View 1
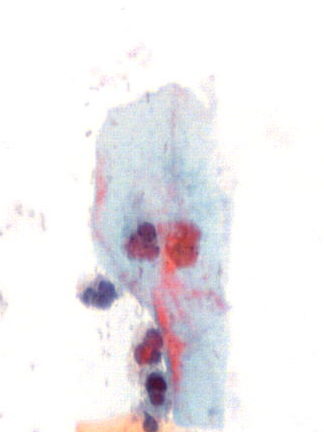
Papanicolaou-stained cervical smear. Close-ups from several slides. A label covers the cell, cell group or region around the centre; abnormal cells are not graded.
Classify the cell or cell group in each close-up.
Read as unsuitable for assessment.
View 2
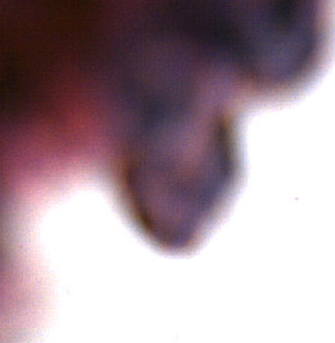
Interpretation: unsuitable for assessment.
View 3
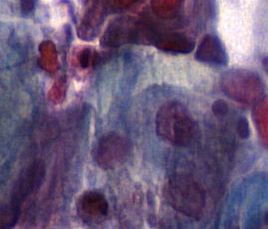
Read as epithelial cell abnormality.
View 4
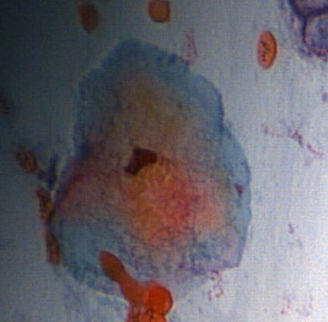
Interpretation: normal cells (NILM).
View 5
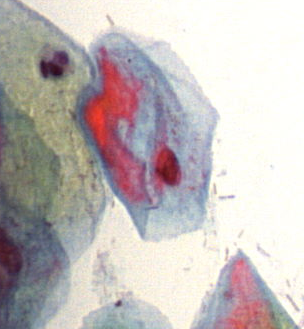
Interpretation: normal cells (NILM).
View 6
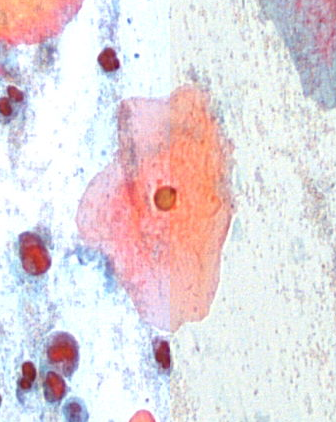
Seen here: normal cells (NILM).